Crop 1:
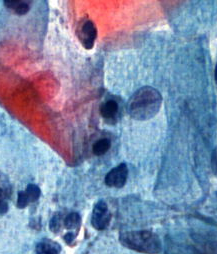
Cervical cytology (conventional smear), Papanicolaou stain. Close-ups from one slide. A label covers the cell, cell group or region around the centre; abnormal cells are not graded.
Screening result: negative for intraepithelial lesion or malignancy (NILM)
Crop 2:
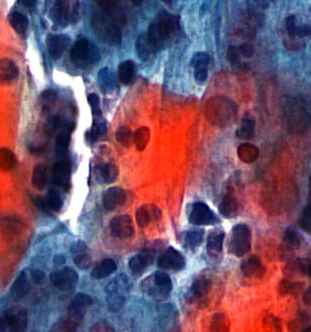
Screening result: negative for intraepithelial lesion or malignancy (NILM)
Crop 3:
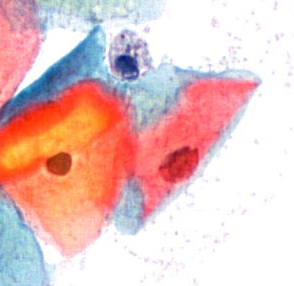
Screening result: negative for intraepithelial lesion or malignancy (NILM)
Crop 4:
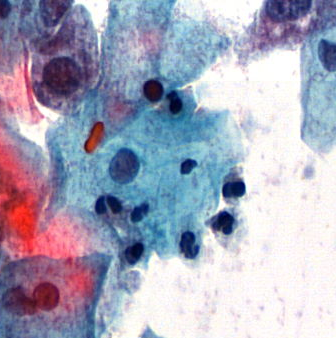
Screening result: negative for intraepithelial lesion or malignancy (NILM)
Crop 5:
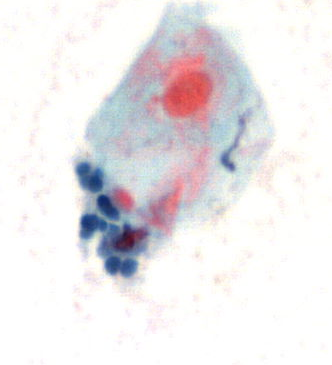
Screening result: negative for intraepithelial lesion or malignancy (NILM)
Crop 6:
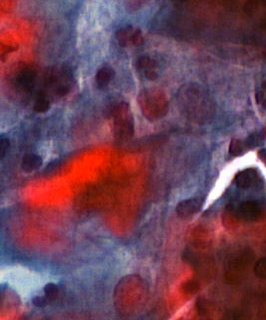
Screening result: negative for intraepithelial lesion or malignancy (NILM)
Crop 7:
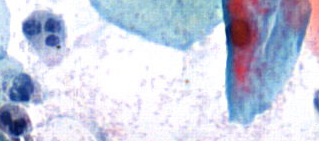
Screening result: negative for intraepithelial lesion or malignancy (NILM)
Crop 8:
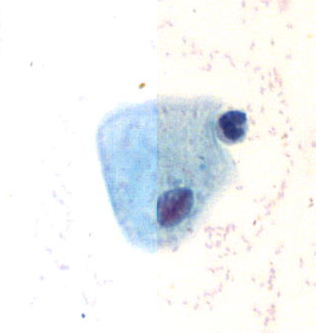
Screening result: negative for intraepithelial lesion or malignancy (NILM)